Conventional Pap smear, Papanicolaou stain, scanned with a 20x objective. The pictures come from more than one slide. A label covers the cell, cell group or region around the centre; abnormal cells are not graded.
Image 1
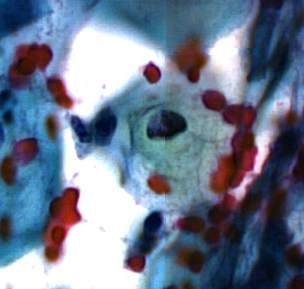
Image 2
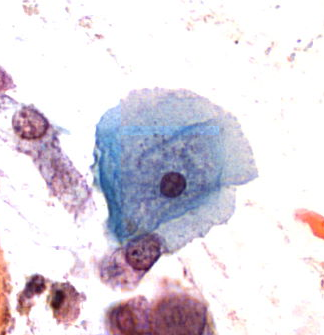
{"image_1": "abnormal cells (epithelial cell abnormality)", "image_2": "normal cells (NILM)"}